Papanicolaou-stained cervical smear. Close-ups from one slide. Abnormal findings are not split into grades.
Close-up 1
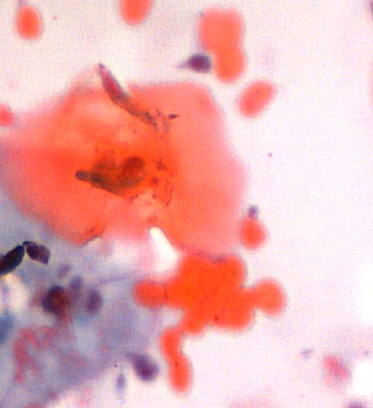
Screening result: negative for intraepithelial lesion or malignancy (NILM)
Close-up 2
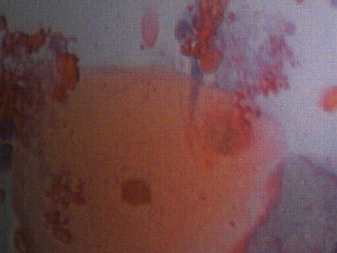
Screening result: negative for intraepithelial lesion or malignancy (NILM)
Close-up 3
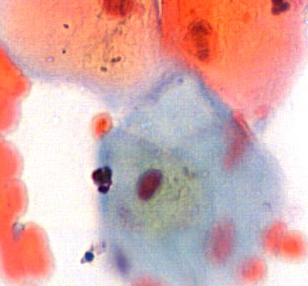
Screening result: negative for intraepithelial lesion or malignancy (NILM)
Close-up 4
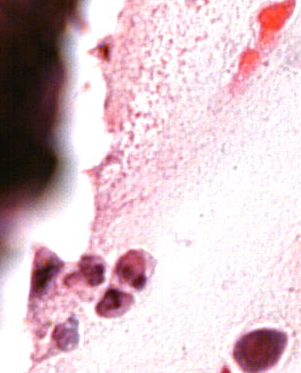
Screening result: not suitable for evaluation
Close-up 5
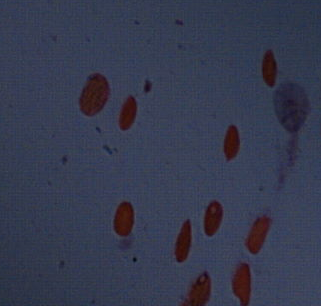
Screening result: not suitable for evaluation
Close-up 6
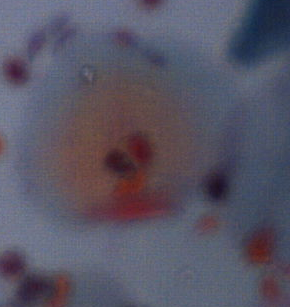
Screening result: not suitable for evaluation